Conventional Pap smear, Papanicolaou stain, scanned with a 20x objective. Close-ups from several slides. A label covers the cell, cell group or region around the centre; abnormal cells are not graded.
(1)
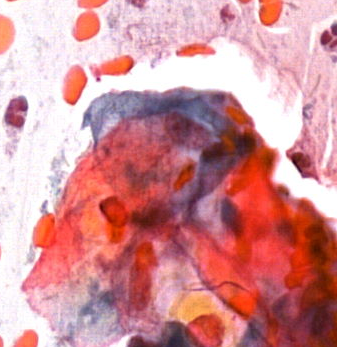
Seen here: not suitable for evaluation.
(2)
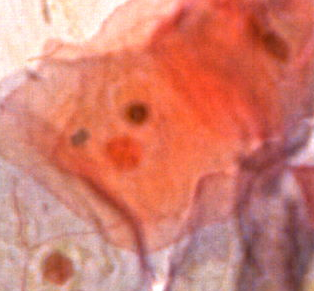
Seen here: normal, NILM.
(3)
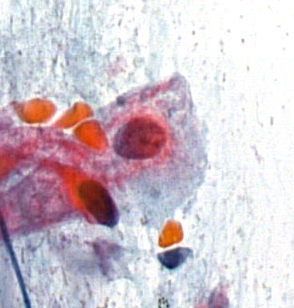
Read as normal, NILM.
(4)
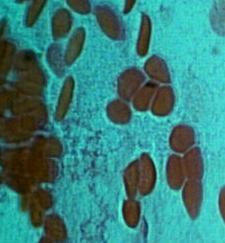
Interpretation: not suitable for evaluation.
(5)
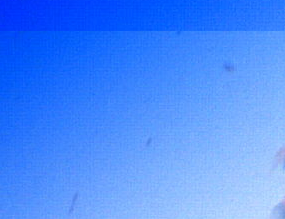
Not suitable for evaluation.
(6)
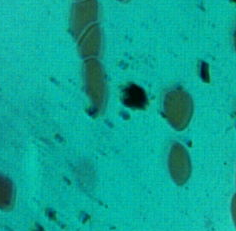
Interpretation: not suitable for evaluation.